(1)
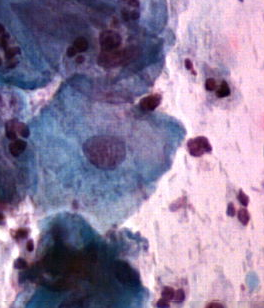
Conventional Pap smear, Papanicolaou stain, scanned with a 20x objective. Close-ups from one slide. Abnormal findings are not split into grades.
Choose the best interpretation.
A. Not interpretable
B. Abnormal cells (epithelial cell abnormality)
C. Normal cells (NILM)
C. Normal cells (NILM)
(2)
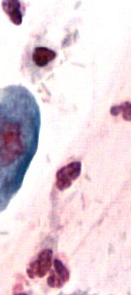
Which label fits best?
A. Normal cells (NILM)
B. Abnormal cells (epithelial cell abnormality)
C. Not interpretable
C. Not interpretable